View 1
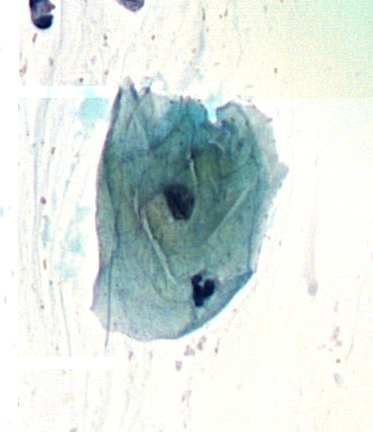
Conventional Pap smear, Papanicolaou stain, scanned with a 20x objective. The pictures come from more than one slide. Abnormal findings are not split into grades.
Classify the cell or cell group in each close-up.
Interpretation: negative for intraepithelial lesion or malignancy (NILM).
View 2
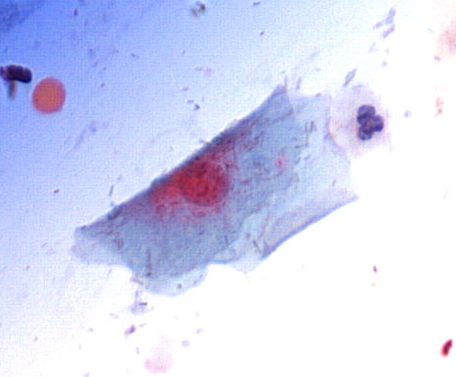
Classified as negative for intraepithelial lesion or malignancy (NILM).
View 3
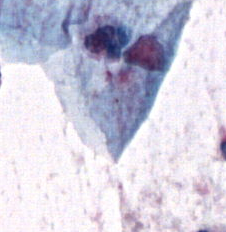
Classified as not interpretable.
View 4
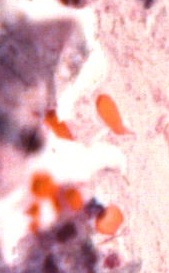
Not interpretable.
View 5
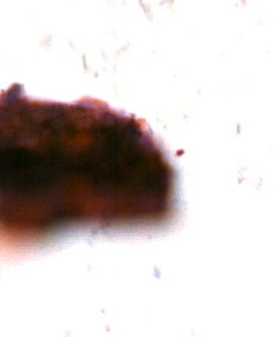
Classified as not interpretable.
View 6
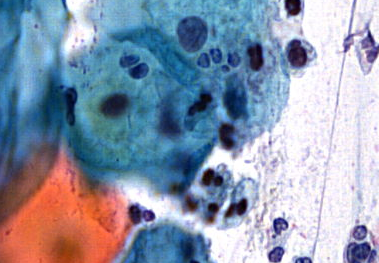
Negative for intraepithelial lesion or malignancy (NILM).